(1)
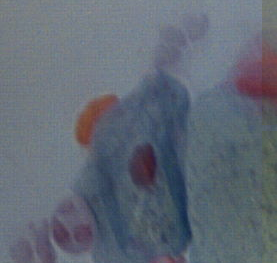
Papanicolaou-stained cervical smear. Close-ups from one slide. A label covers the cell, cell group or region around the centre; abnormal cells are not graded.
Normal, NILM.
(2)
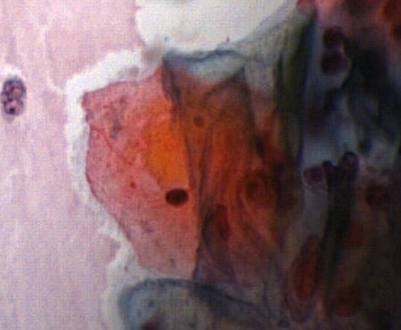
Interpretation: normal, NILM.
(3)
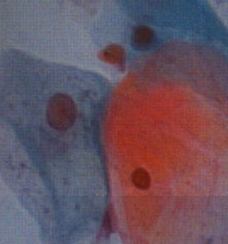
Normal, NILM.